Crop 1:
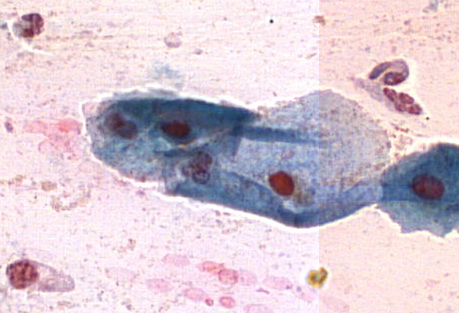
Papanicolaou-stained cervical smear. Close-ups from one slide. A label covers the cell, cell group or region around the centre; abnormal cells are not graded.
{"screening_result": "normal cells (NILM)"}
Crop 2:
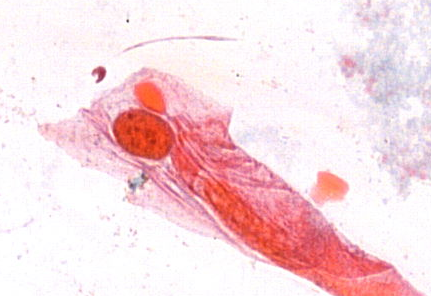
{"screening_result": "abnormal cells (epithelial cell abnormality)"}
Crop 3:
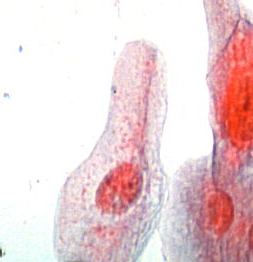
{"screening_result": "abnormal cells (epithelial cell abnormality)"}
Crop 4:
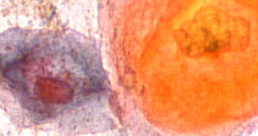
{"screening_result": "abnormal cells (epithelial cell abnormality)"}
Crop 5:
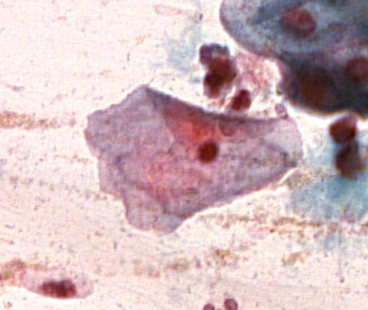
{"screening_result": "normal cells (NILM)"}